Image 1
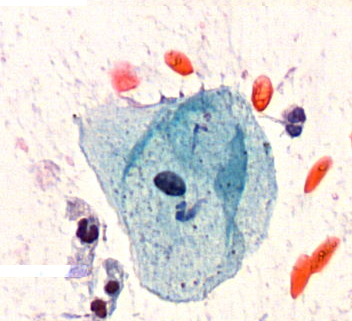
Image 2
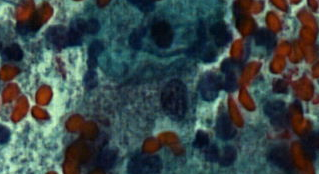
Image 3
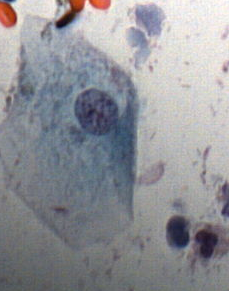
Papanicolaou-stained cervical smear.
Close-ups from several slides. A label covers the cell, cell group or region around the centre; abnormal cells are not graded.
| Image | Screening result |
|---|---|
| 1 | negative for intraepithelial lesion or malignancy (NILM) |
| 2 | not interpretable |
| 3 | negative for intraepithelial lesion or malignancy (NILM) |